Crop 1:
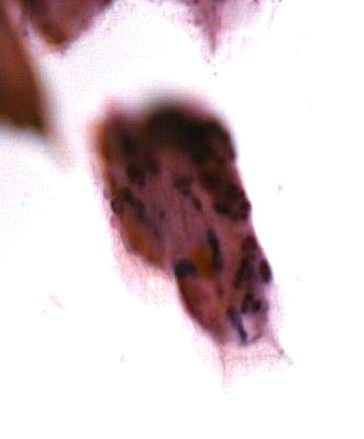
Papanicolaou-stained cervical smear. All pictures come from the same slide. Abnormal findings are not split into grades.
Classified as not suitable for evaluation.
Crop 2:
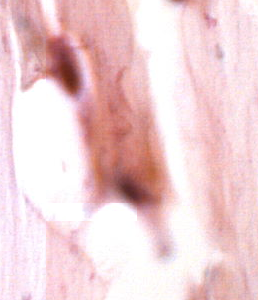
Seen here: not suitable for evaluation.
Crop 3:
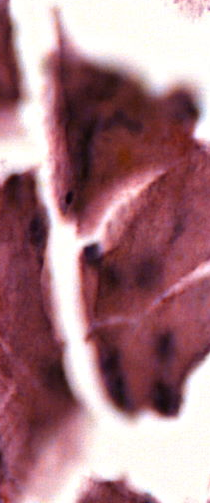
Classified as not suitable for evaluation.
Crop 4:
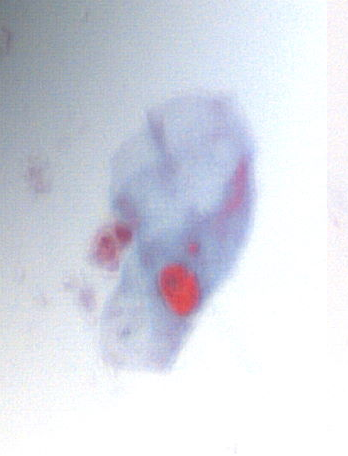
Not suitable for evaluation.